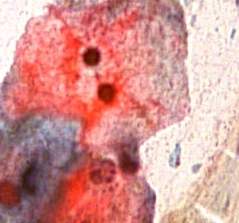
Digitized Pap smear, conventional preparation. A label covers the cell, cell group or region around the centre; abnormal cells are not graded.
{"screening_result": "normal cells (NILM)"}